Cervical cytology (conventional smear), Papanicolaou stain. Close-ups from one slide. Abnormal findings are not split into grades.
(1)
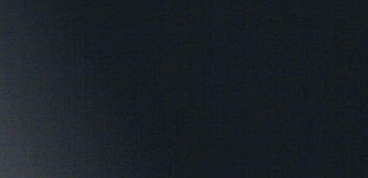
Unsuitable for assessment.
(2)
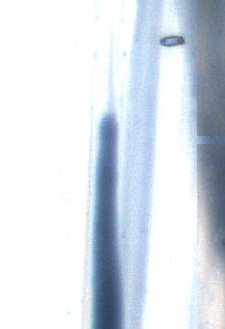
Classified as unsuitable for assessment.
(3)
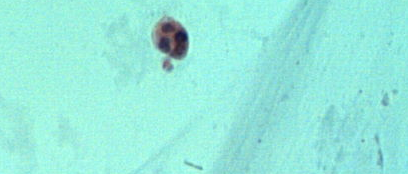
Interpretation: unsuitable for assessment.
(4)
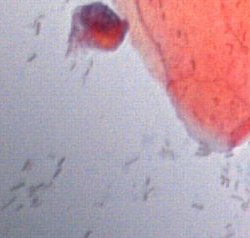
Interpretation: unsuitable for assessment.
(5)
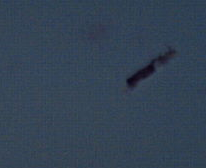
Classified as unsuitable for assessment.